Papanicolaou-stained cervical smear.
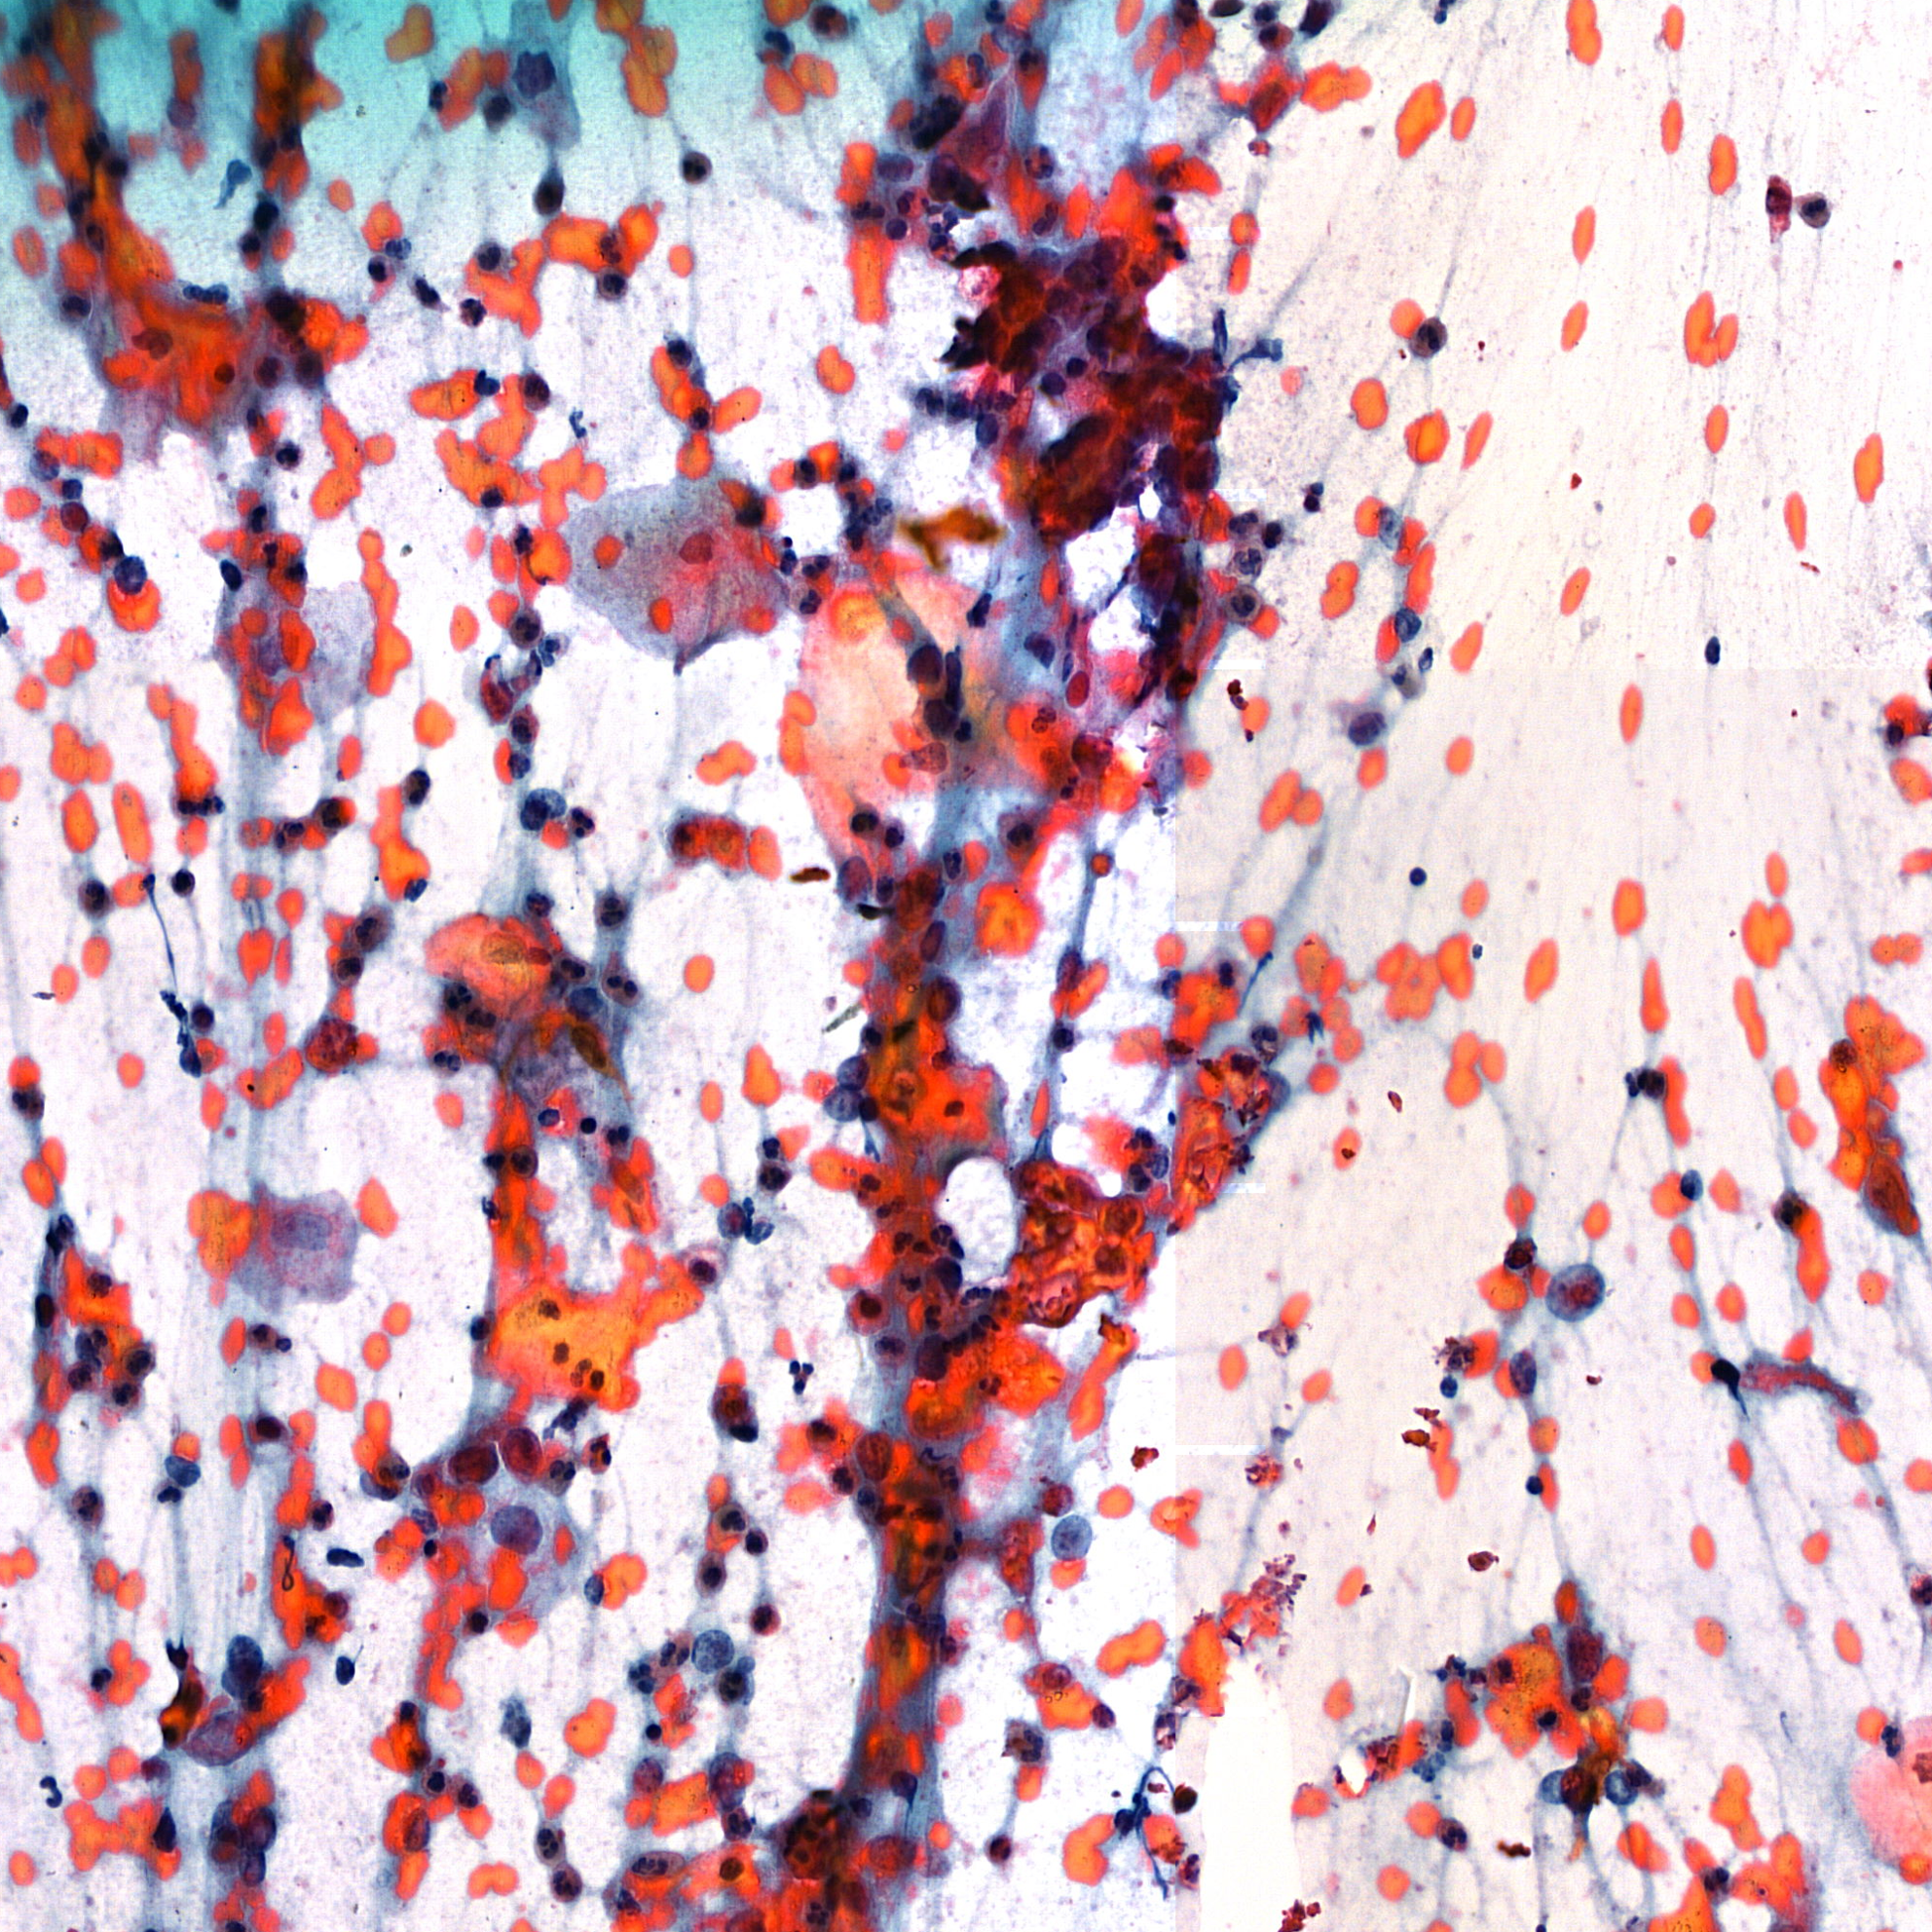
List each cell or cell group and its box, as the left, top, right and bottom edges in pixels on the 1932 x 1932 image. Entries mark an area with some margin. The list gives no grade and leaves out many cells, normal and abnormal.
- left=975, top=284, right=1241, bottom=539: abnormal cells (epithelial cell abnormality)
- left=99, top=1107, right=438, bottom=1386: abnormal cells (epithelial cell abnormality)
- left=1377, top=1543, right=1739, bottom=1860: abnormal cells (epithelial cell abnormality)
- left=612, top=1749, right=997, bottom=1932: abnormal cells (epithelial cell abnormality)